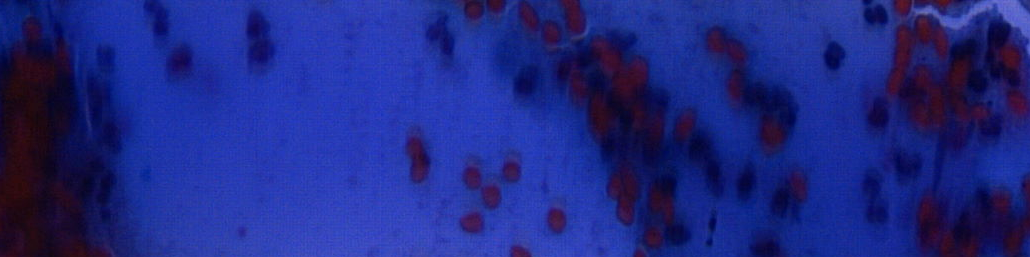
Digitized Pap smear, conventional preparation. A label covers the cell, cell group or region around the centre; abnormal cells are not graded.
{"screening_result": "not interpretable"}